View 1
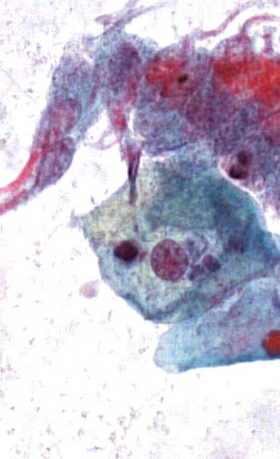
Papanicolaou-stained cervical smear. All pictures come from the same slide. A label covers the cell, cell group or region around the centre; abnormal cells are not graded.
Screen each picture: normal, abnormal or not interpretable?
Seen here: abnormal cells (epithelial cell abnormality).
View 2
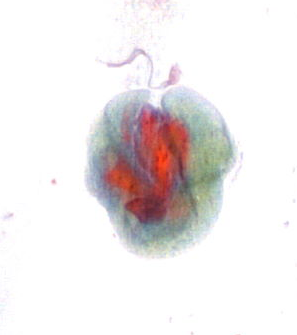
Read as abnormal cells (epithelial cell abnormality).
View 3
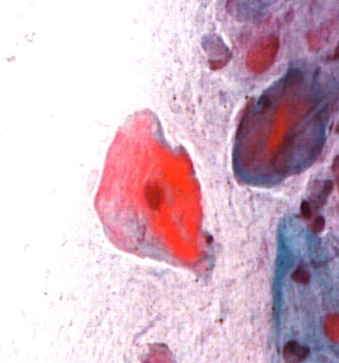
Normal cells (NILM).
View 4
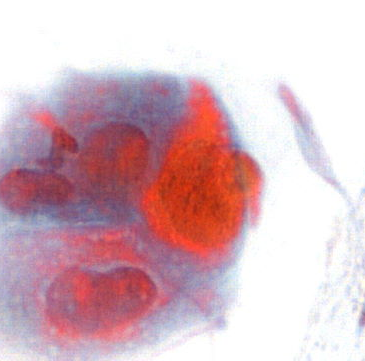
Abnormal cells (epithelial cell abnormality).